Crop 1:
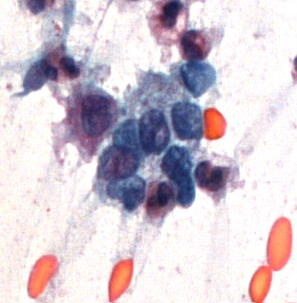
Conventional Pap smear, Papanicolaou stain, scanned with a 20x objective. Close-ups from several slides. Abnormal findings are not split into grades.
Abnormal cells (epithelial cell abnormality).
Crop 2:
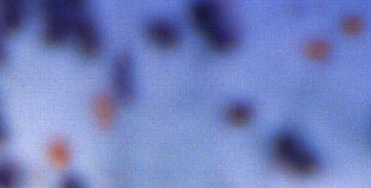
Interpretation: not interpretable.
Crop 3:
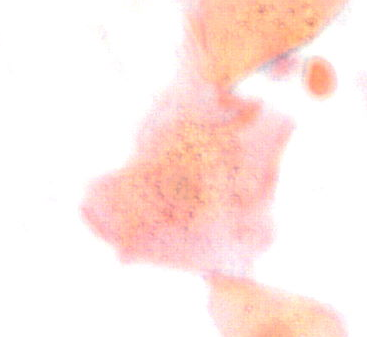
Classified as not interpretable.
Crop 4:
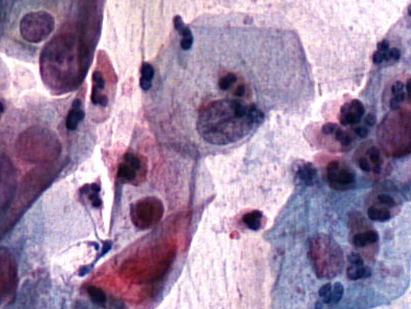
Seen here: abnormal cells (epithelial cell abnormality).